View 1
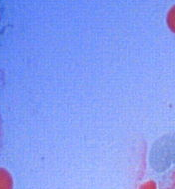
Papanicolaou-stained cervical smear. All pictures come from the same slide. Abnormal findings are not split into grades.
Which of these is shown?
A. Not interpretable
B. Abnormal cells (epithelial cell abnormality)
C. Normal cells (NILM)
A. Not interpretable
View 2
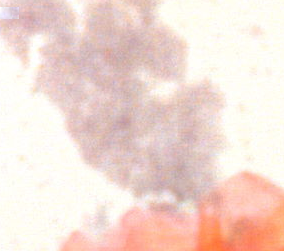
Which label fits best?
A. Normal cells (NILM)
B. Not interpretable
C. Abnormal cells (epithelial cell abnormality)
B. Not interpretable
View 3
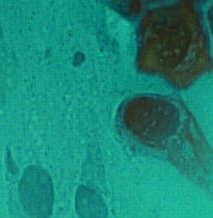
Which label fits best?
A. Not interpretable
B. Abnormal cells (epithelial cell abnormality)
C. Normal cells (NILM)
B. Abnormal cells (epithelial cell abnormality)